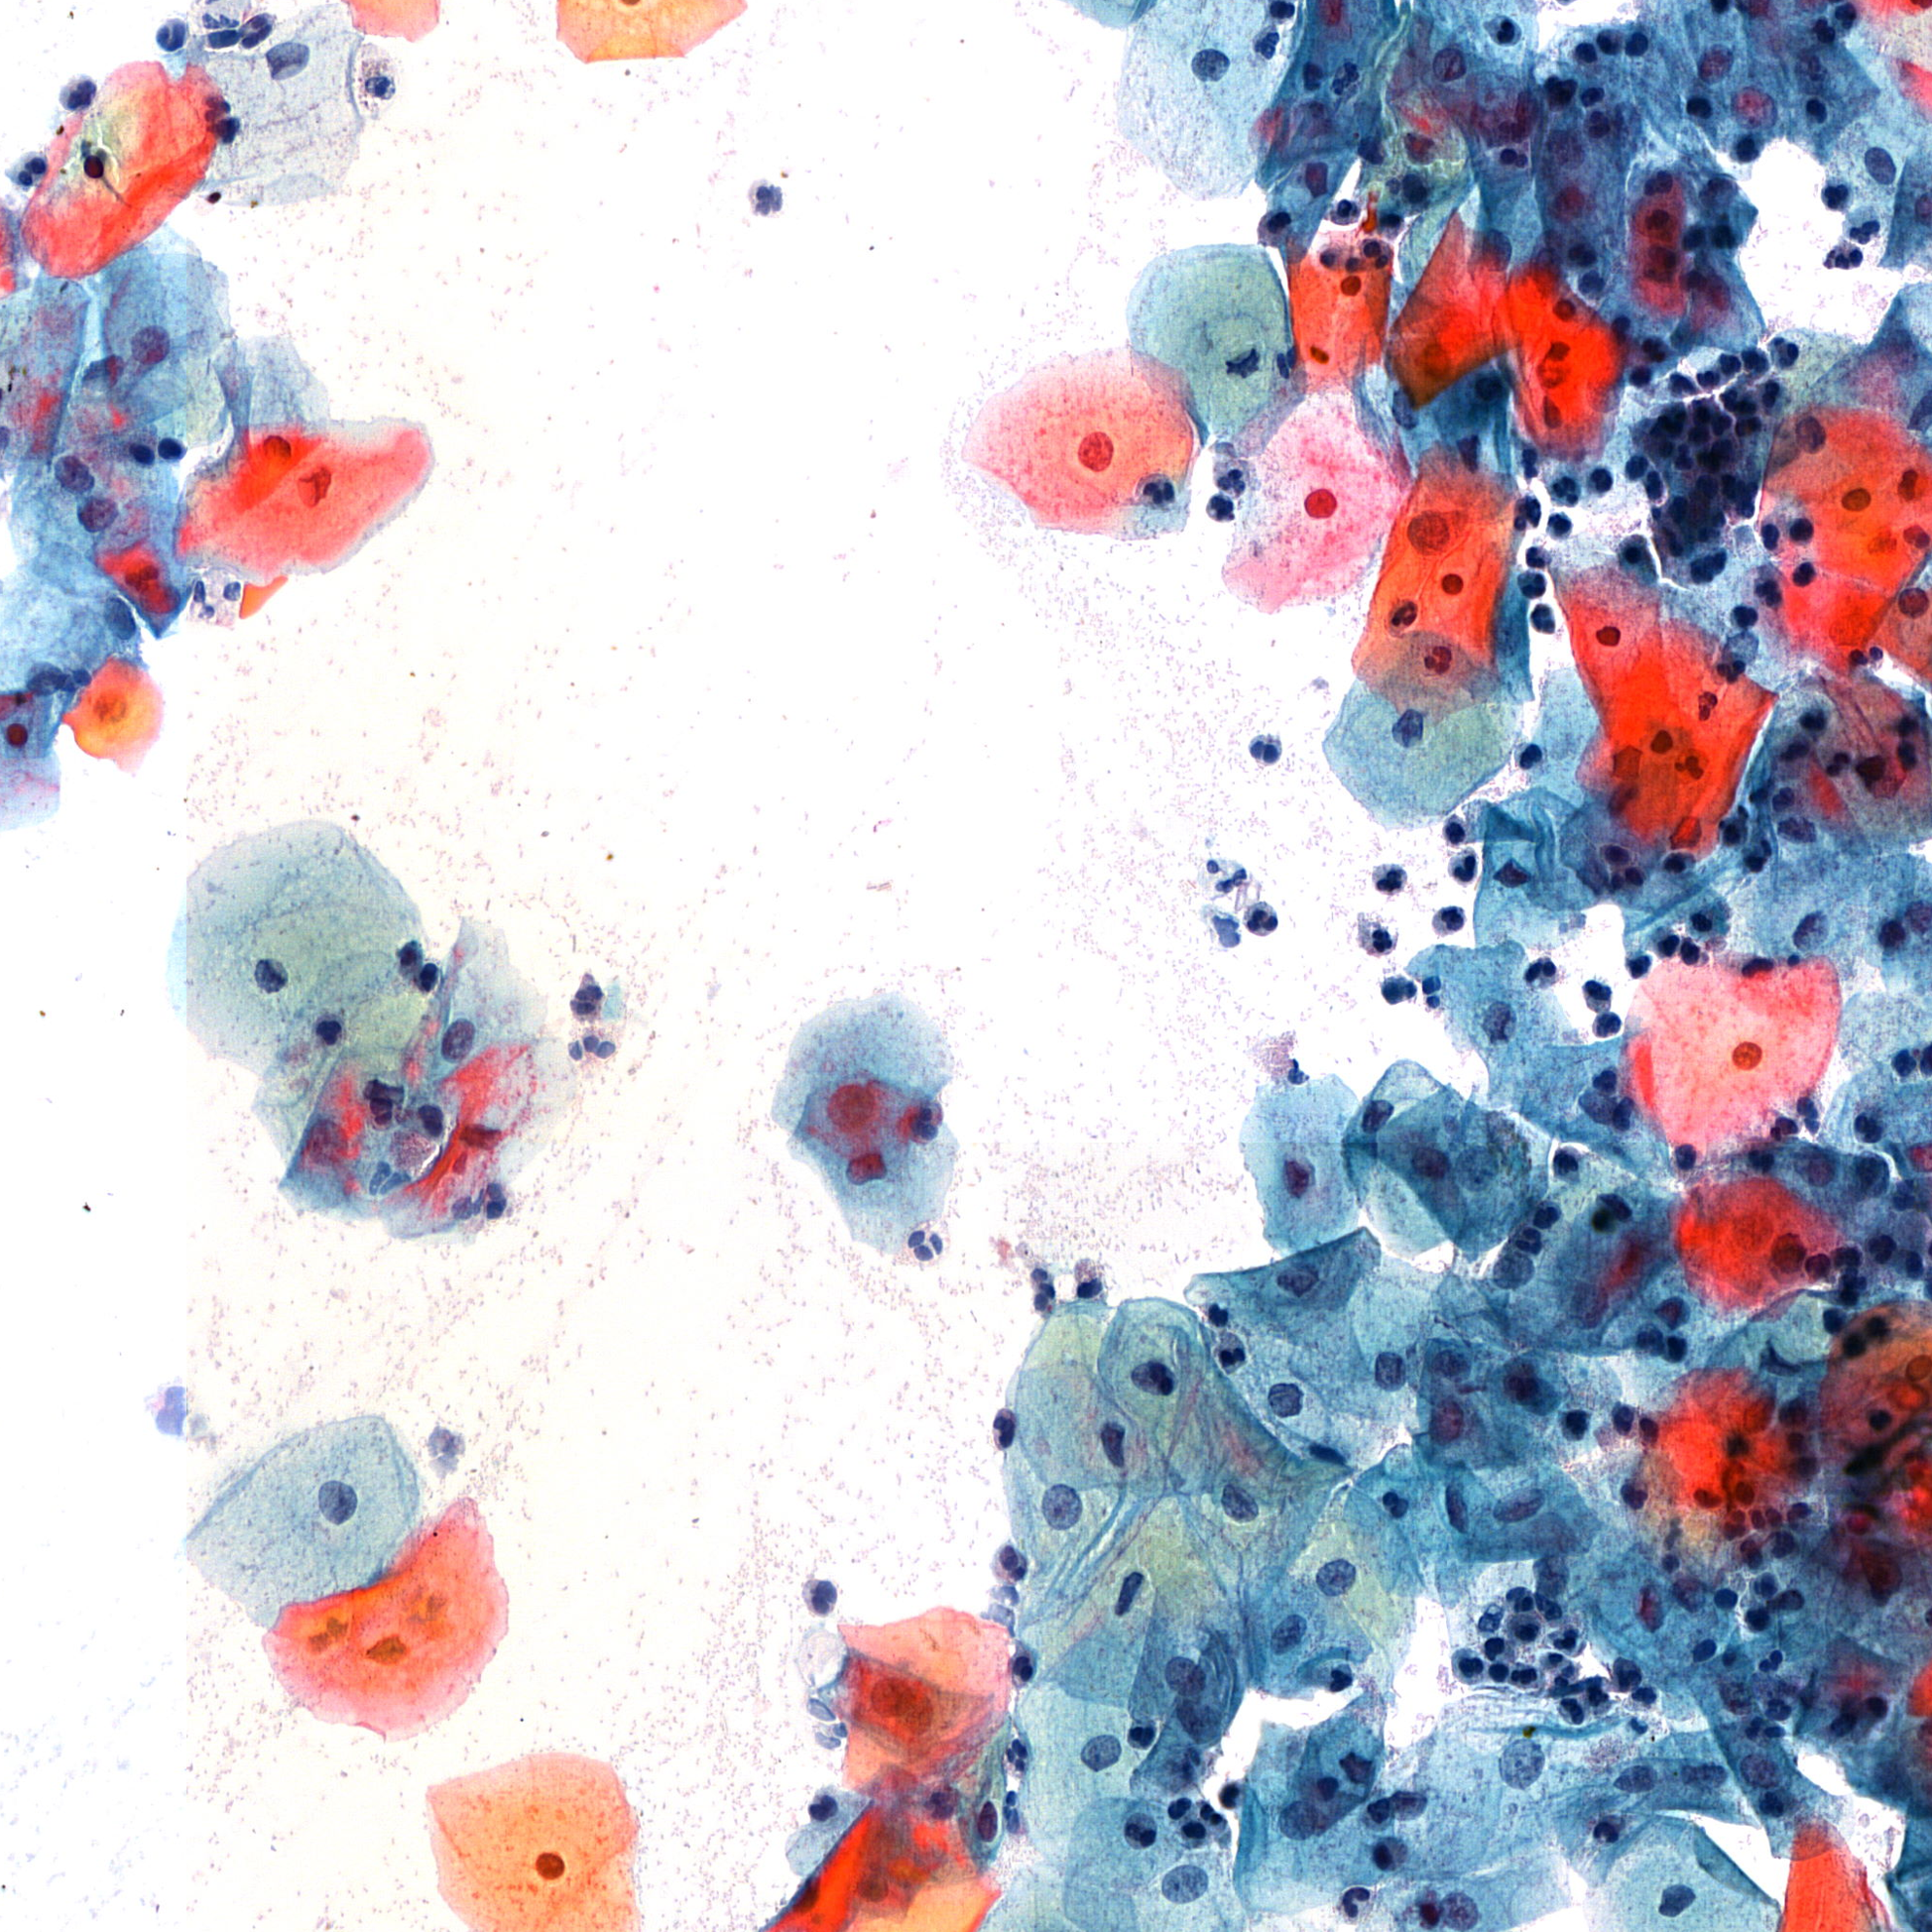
Conventional Pap smear, Papanicolaou stain, scanned with a 20x objective.
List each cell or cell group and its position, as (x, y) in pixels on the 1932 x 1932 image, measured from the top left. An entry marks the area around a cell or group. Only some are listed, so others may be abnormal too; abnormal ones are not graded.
Normal, NILM at (170, 118)
Normal, NILM at (120, 301)
Normal, NILM at (1213, 307)
Normal, NILM at (1499, 341)
Normal, NILM at (1091, 448)
Normal, NILM at (299, 487)
Normal, NILM at (1847, 539)
Normal, NILM at (1859, 855)
Normal, NILM at (305, 915)
Normal, NILM at (870, 1129)
Normal, NILM at (1818, 1244)
Normal, NILM at (1662, 1265)
Normal, NILM at (1497, 1309)
Normal, NILM at (1721, 1459)
Normal, NILM at (386, 1587)
Normal, NILM at (1886, 1751)
Normal, NILM at (537, 1816)